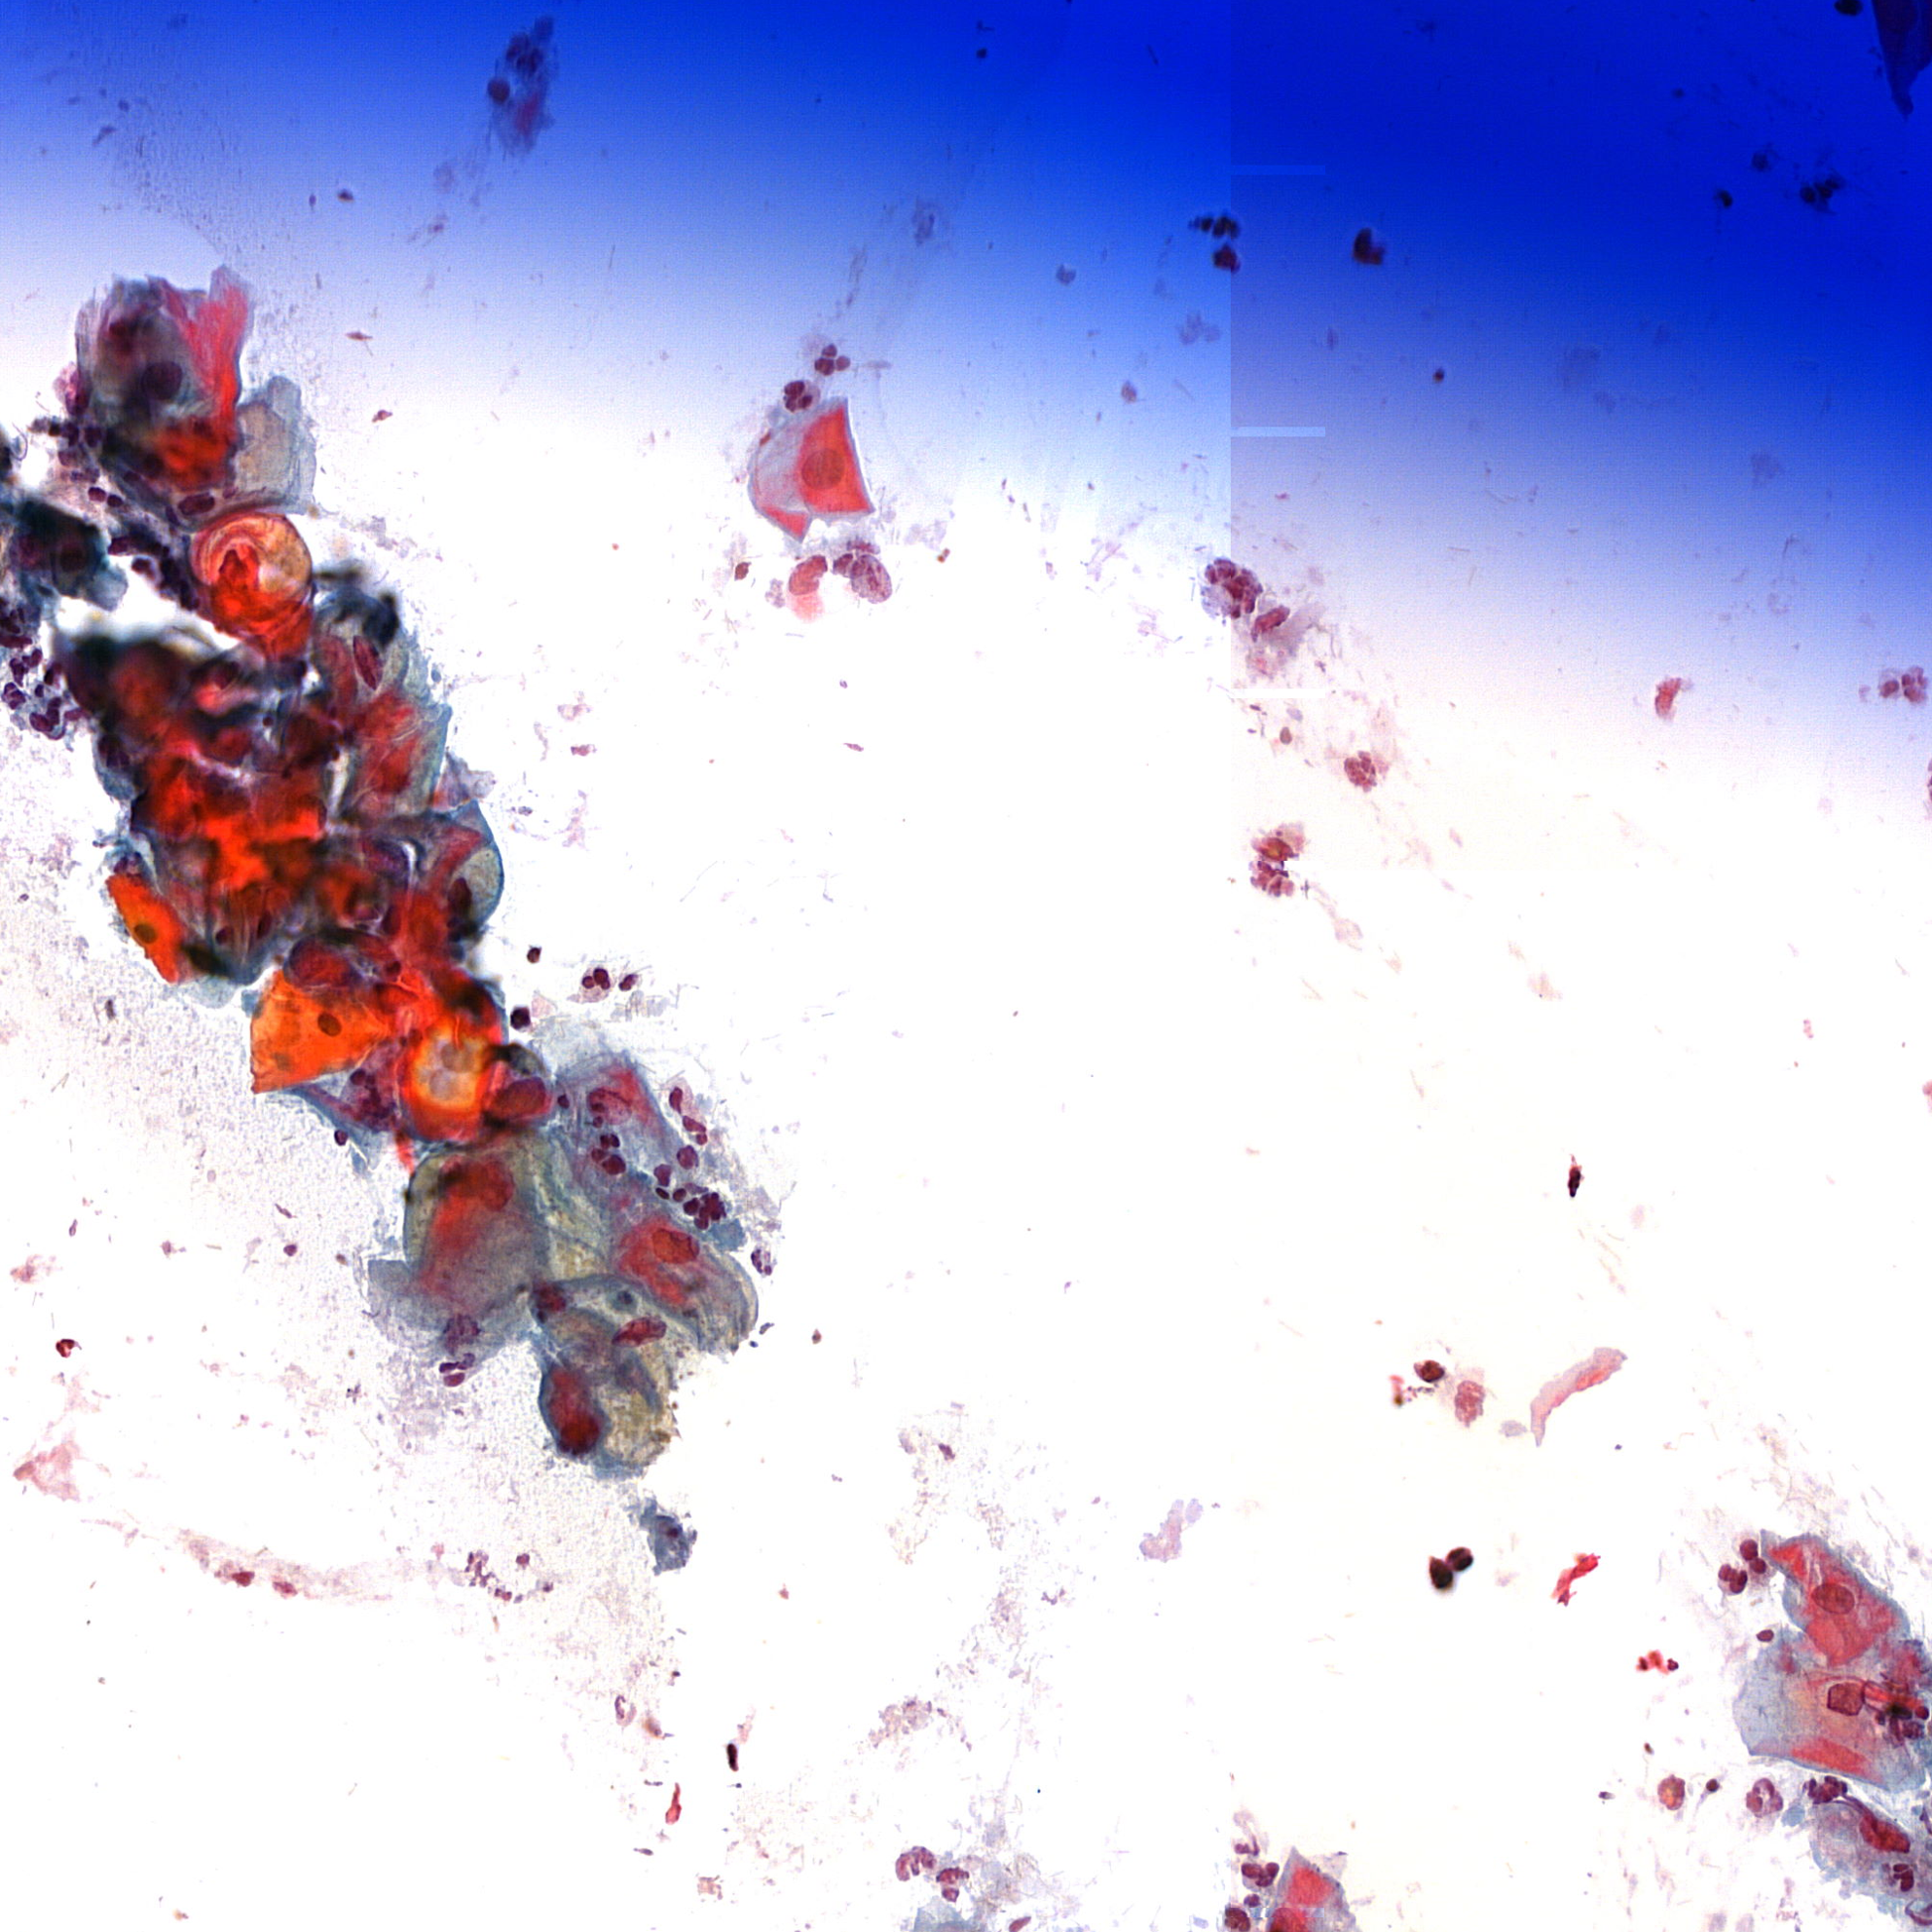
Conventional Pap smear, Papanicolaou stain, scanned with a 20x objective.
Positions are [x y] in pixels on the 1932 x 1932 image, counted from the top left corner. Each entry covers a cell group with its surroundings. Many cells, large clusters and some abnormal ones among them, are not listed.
- [171 368]: normal cells (NILM)
- [271 461]: epithelial cell abnormality
- [469 1234]: normal cells (NILM)
- [648 1341]: normal cells (NILM)
- [1812 1672]: normal cells (NILM)